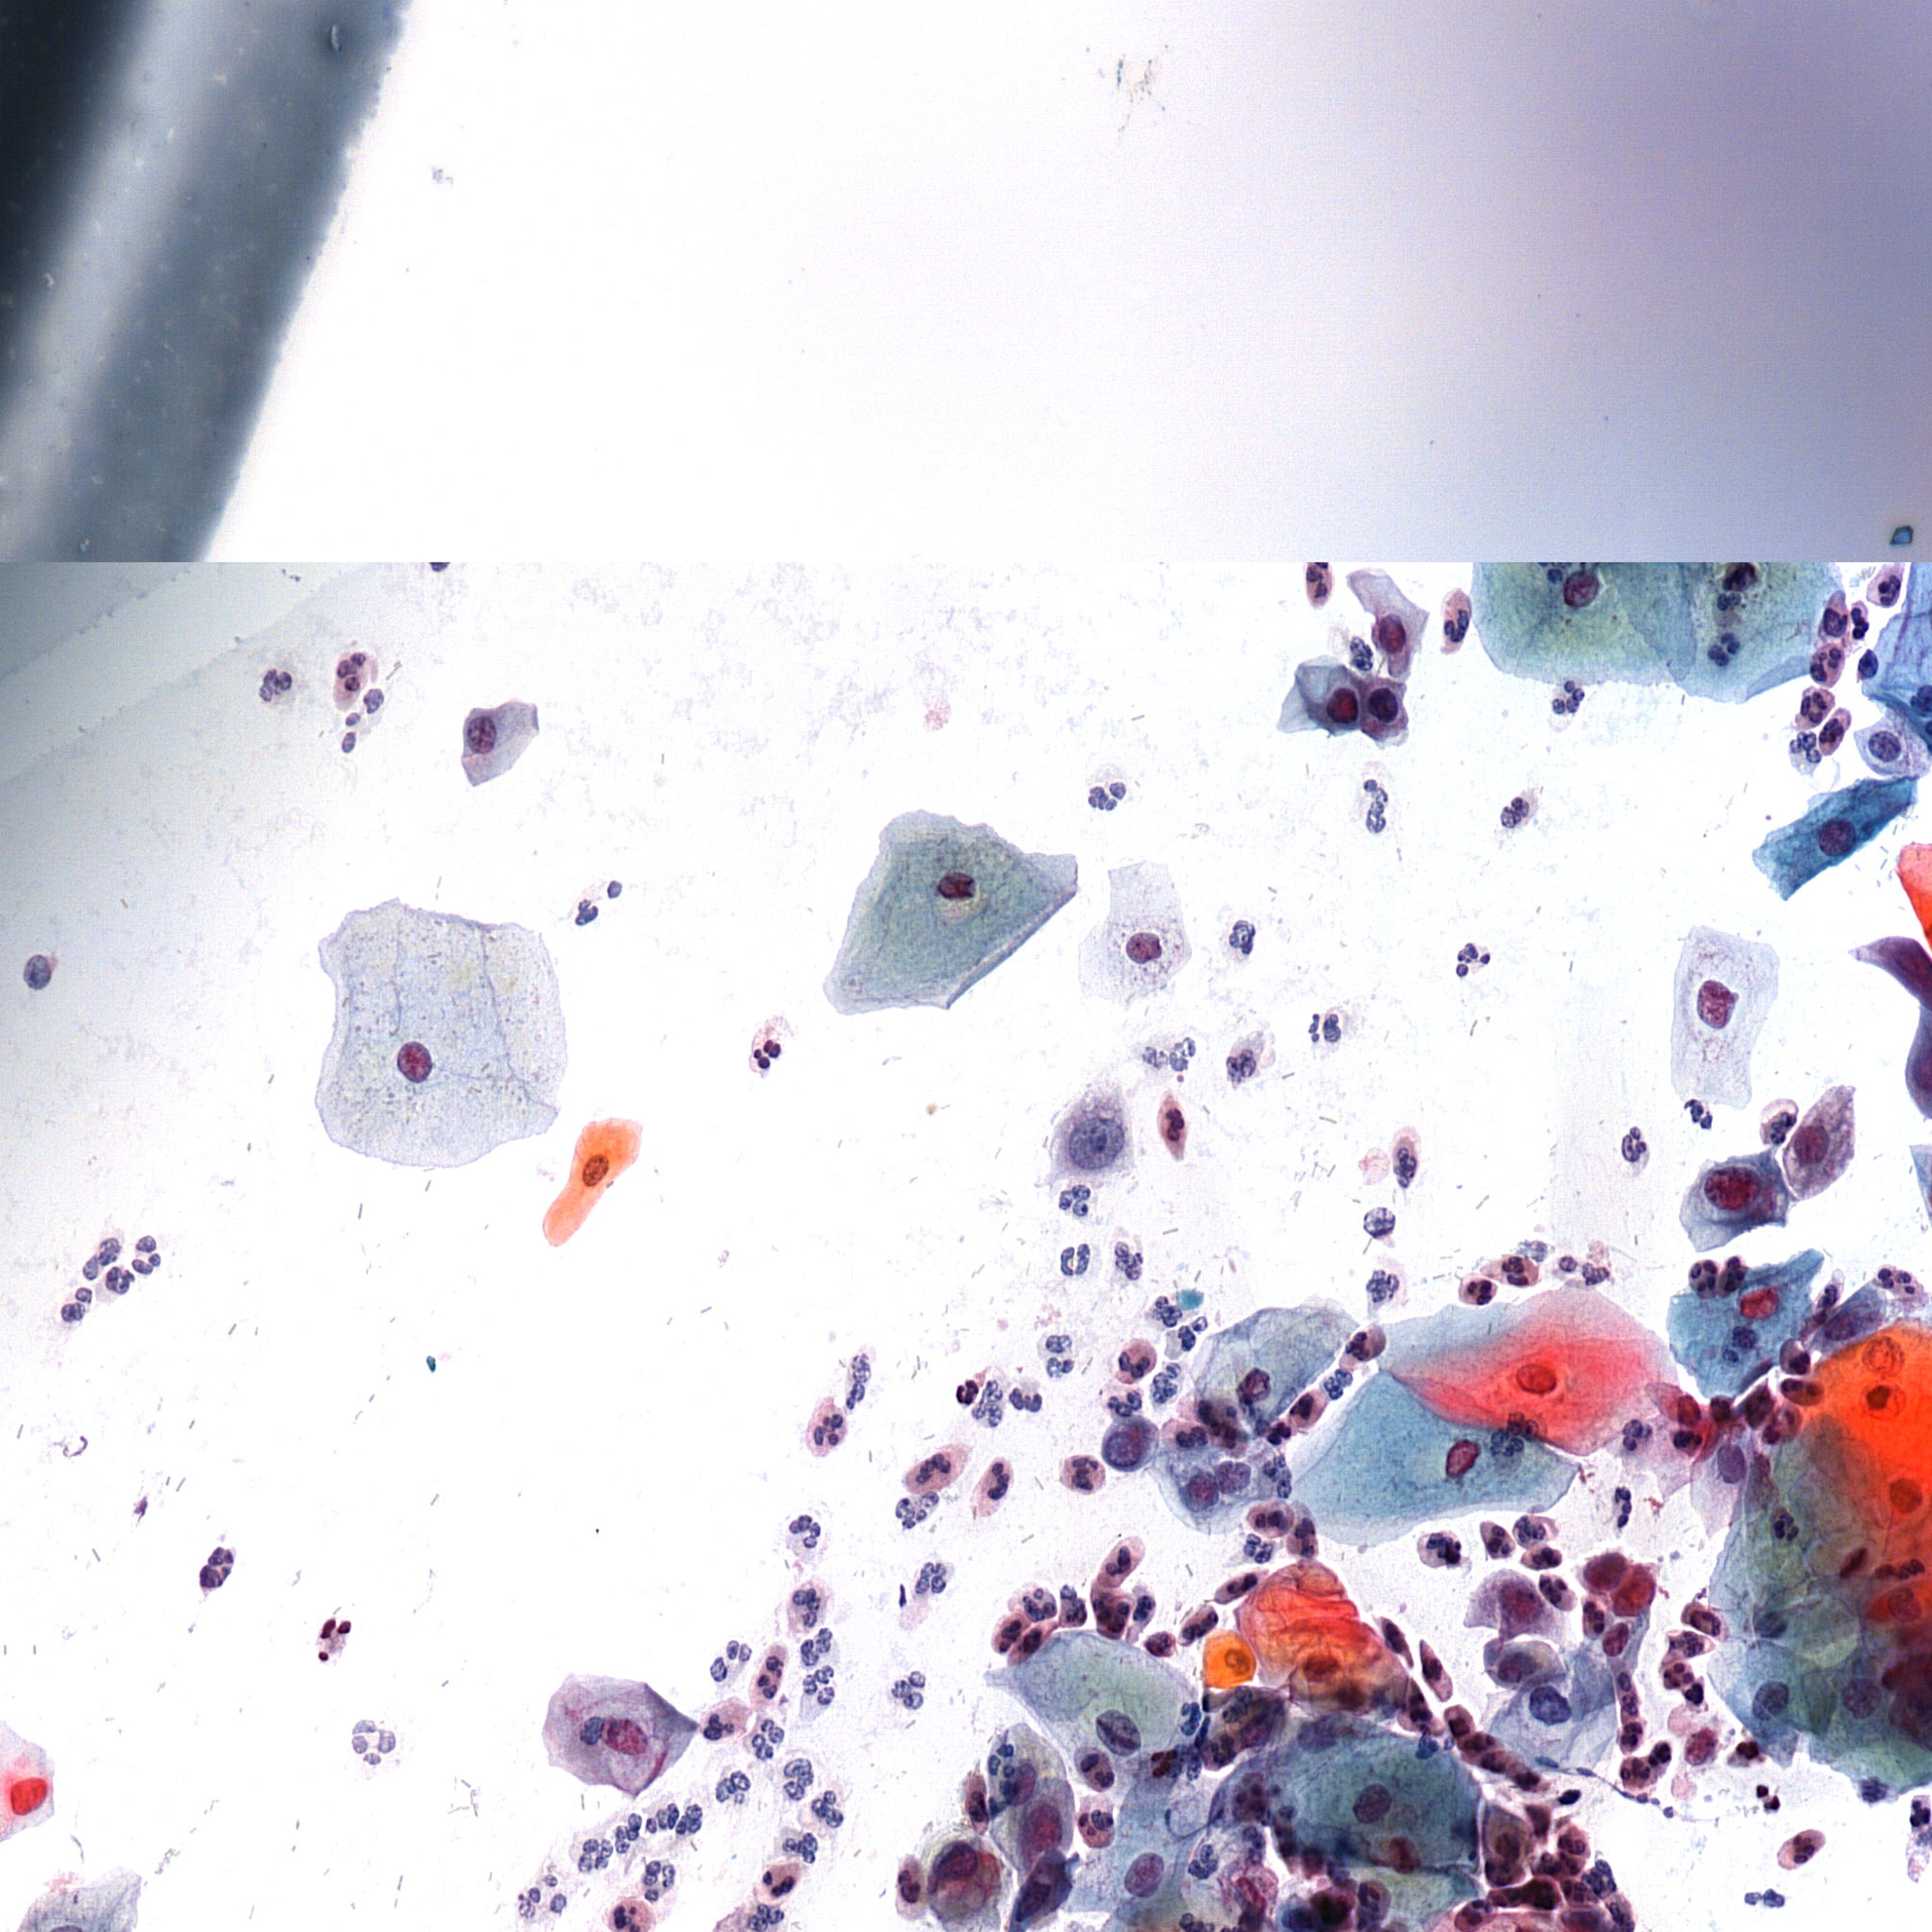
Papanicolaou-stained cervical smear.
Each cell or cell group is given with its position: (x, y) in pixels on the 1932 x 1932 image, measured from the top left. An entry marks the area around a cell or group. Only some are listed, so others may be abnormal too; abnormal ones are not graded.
Negative for intraepithelial lesion or malignancy (NILM): (1654, 620); (1898, 658); (953, 910); (1386, 1453); (1312, 1635)